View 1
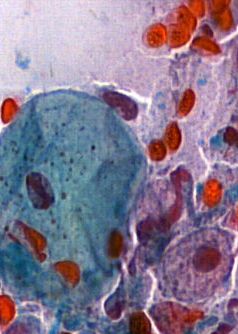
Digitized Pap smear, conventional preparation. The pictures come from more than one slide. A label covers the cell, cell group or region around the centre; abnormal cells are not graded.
{"screening_result": "normal cells (NILM)"}
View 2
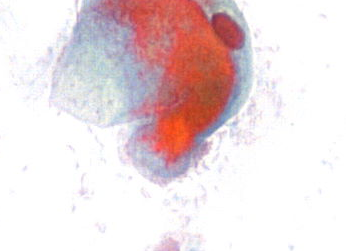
{"screening_result": "normal cells (NILM)"}
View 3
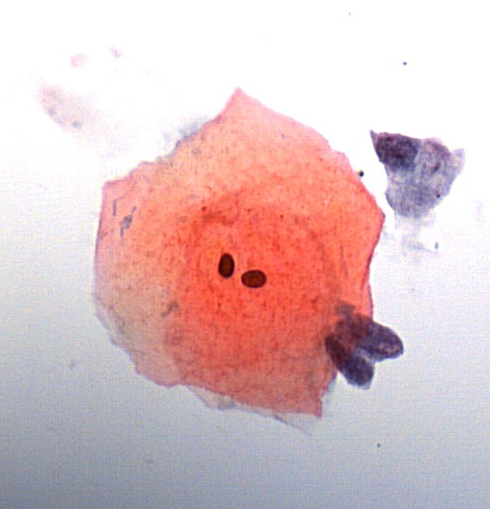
{"screening_result": "normal cells (NILM)"}
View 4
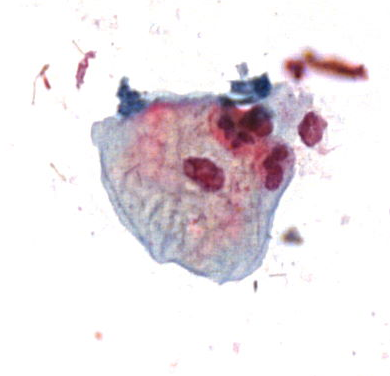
{"screening_result": "normal cells (NILM)"}
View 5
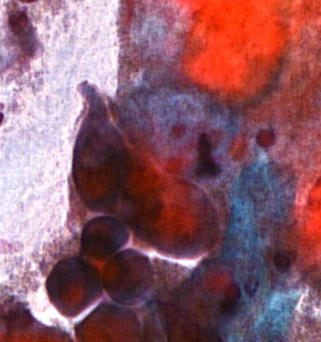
{"screening_result": "not interpretable"}